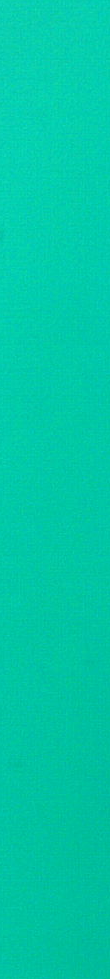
Conventional Pap smear, Papanicolaou stain, scanned with a 20x objective.
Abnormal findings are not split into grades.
{"screening_result": "not interpretable"}